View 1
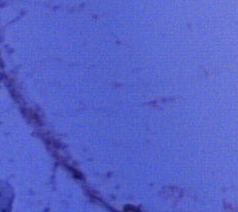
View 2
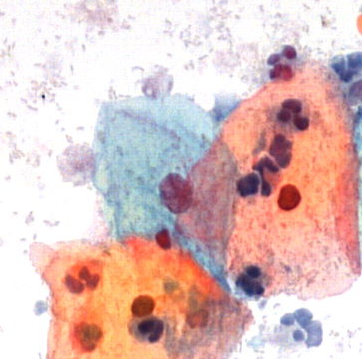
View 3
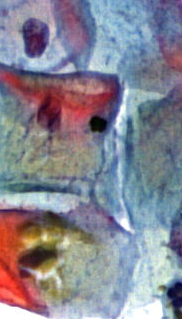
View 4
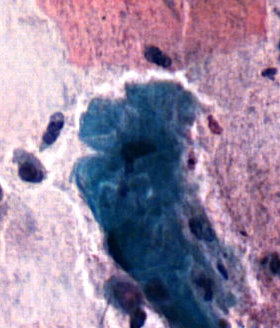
Papanicolaou-stained cervical smear.
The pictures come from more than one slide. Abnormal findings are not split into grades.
View 1: not interpretable
View 2: negative for intraepithelial lesion or malignancy (NILM)
View 3: negative for intraepithelial lesion or malignancy (NILM)
View 4: not interpretable